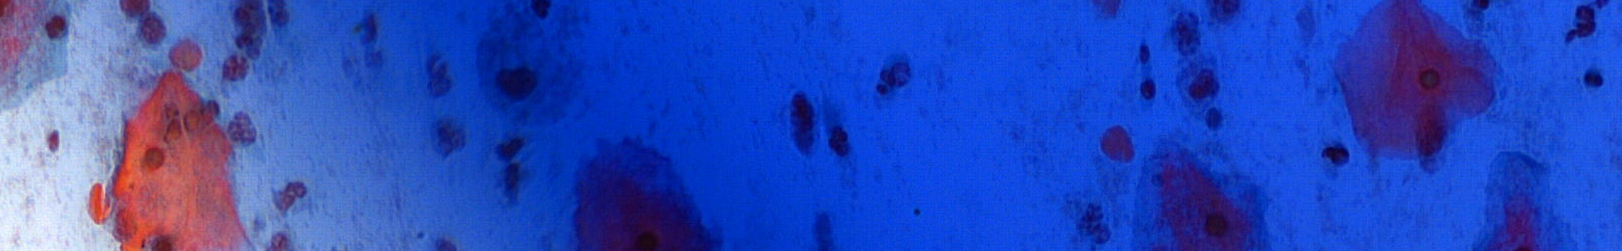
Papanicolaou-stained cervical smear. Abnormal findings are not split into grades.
Screening result: normal, NILM